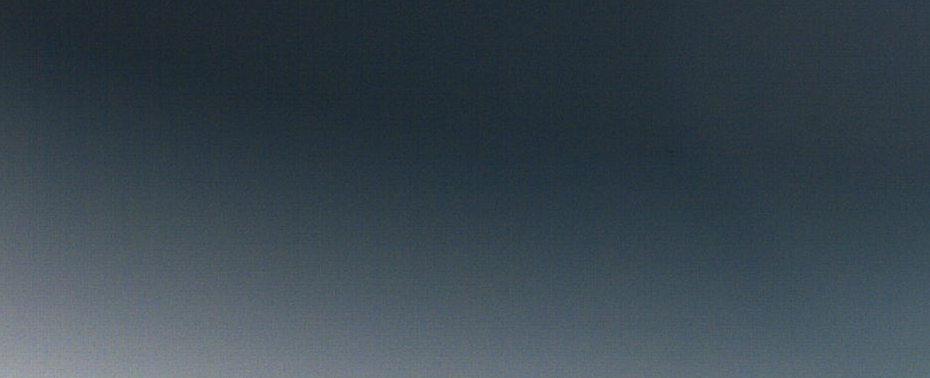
Digitized Pap smear, conventional preparation.
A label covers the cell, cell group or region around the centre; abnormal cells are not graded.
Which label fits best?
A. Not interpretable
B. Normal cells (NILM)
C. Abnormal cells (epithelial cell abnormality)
A. Not interpretable